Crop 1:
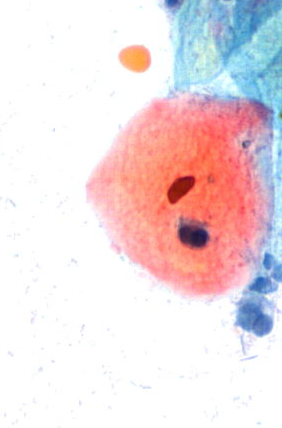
Conventional Pap smear, Papanicolaou stain, scanned with a 20x objective.
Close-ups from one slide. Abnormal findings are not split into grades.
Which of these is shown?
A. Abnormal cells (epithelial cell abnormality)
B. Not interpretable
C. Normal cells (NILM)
C. Normal cells (NILM)
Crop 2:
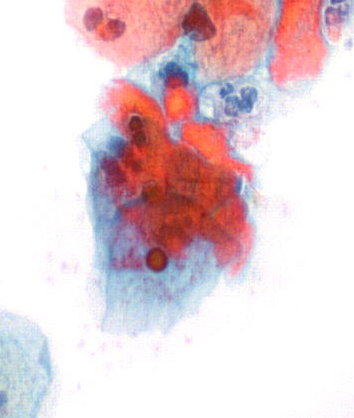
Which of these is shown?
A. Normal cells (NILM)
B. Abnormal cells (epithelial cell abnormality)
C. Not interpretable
A. Normal cells (NILM)
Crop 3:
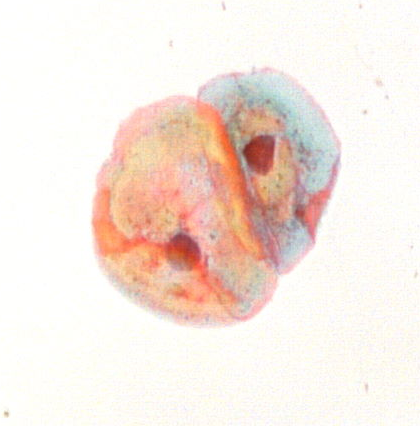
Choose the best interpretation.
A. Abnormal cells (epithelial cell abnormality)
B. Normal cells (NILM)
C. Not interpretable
B. Normal cells (NILM)